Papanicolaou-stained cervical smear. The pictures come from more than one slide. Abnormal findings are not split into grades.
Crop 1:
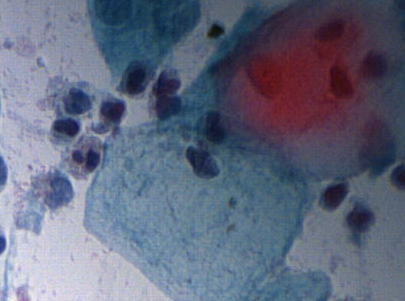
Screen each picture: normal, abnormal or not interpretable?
Classified as no epithelial abnormality (NILM).
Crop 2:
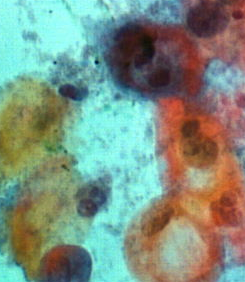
Read as not interpretable.
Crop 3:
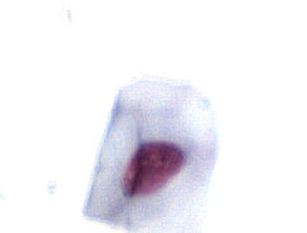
Read as abnormal epithelial cells.
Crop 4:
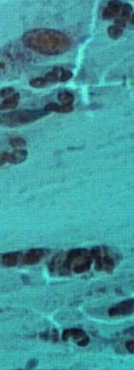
Seen here: not interpretable.
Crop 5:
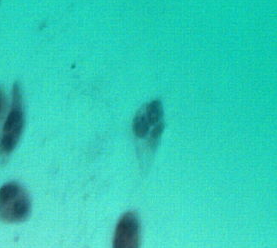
Seen here: not interpretable.
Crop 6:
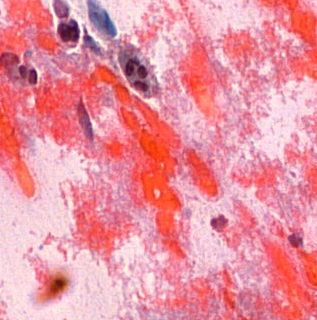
Not interpretable.